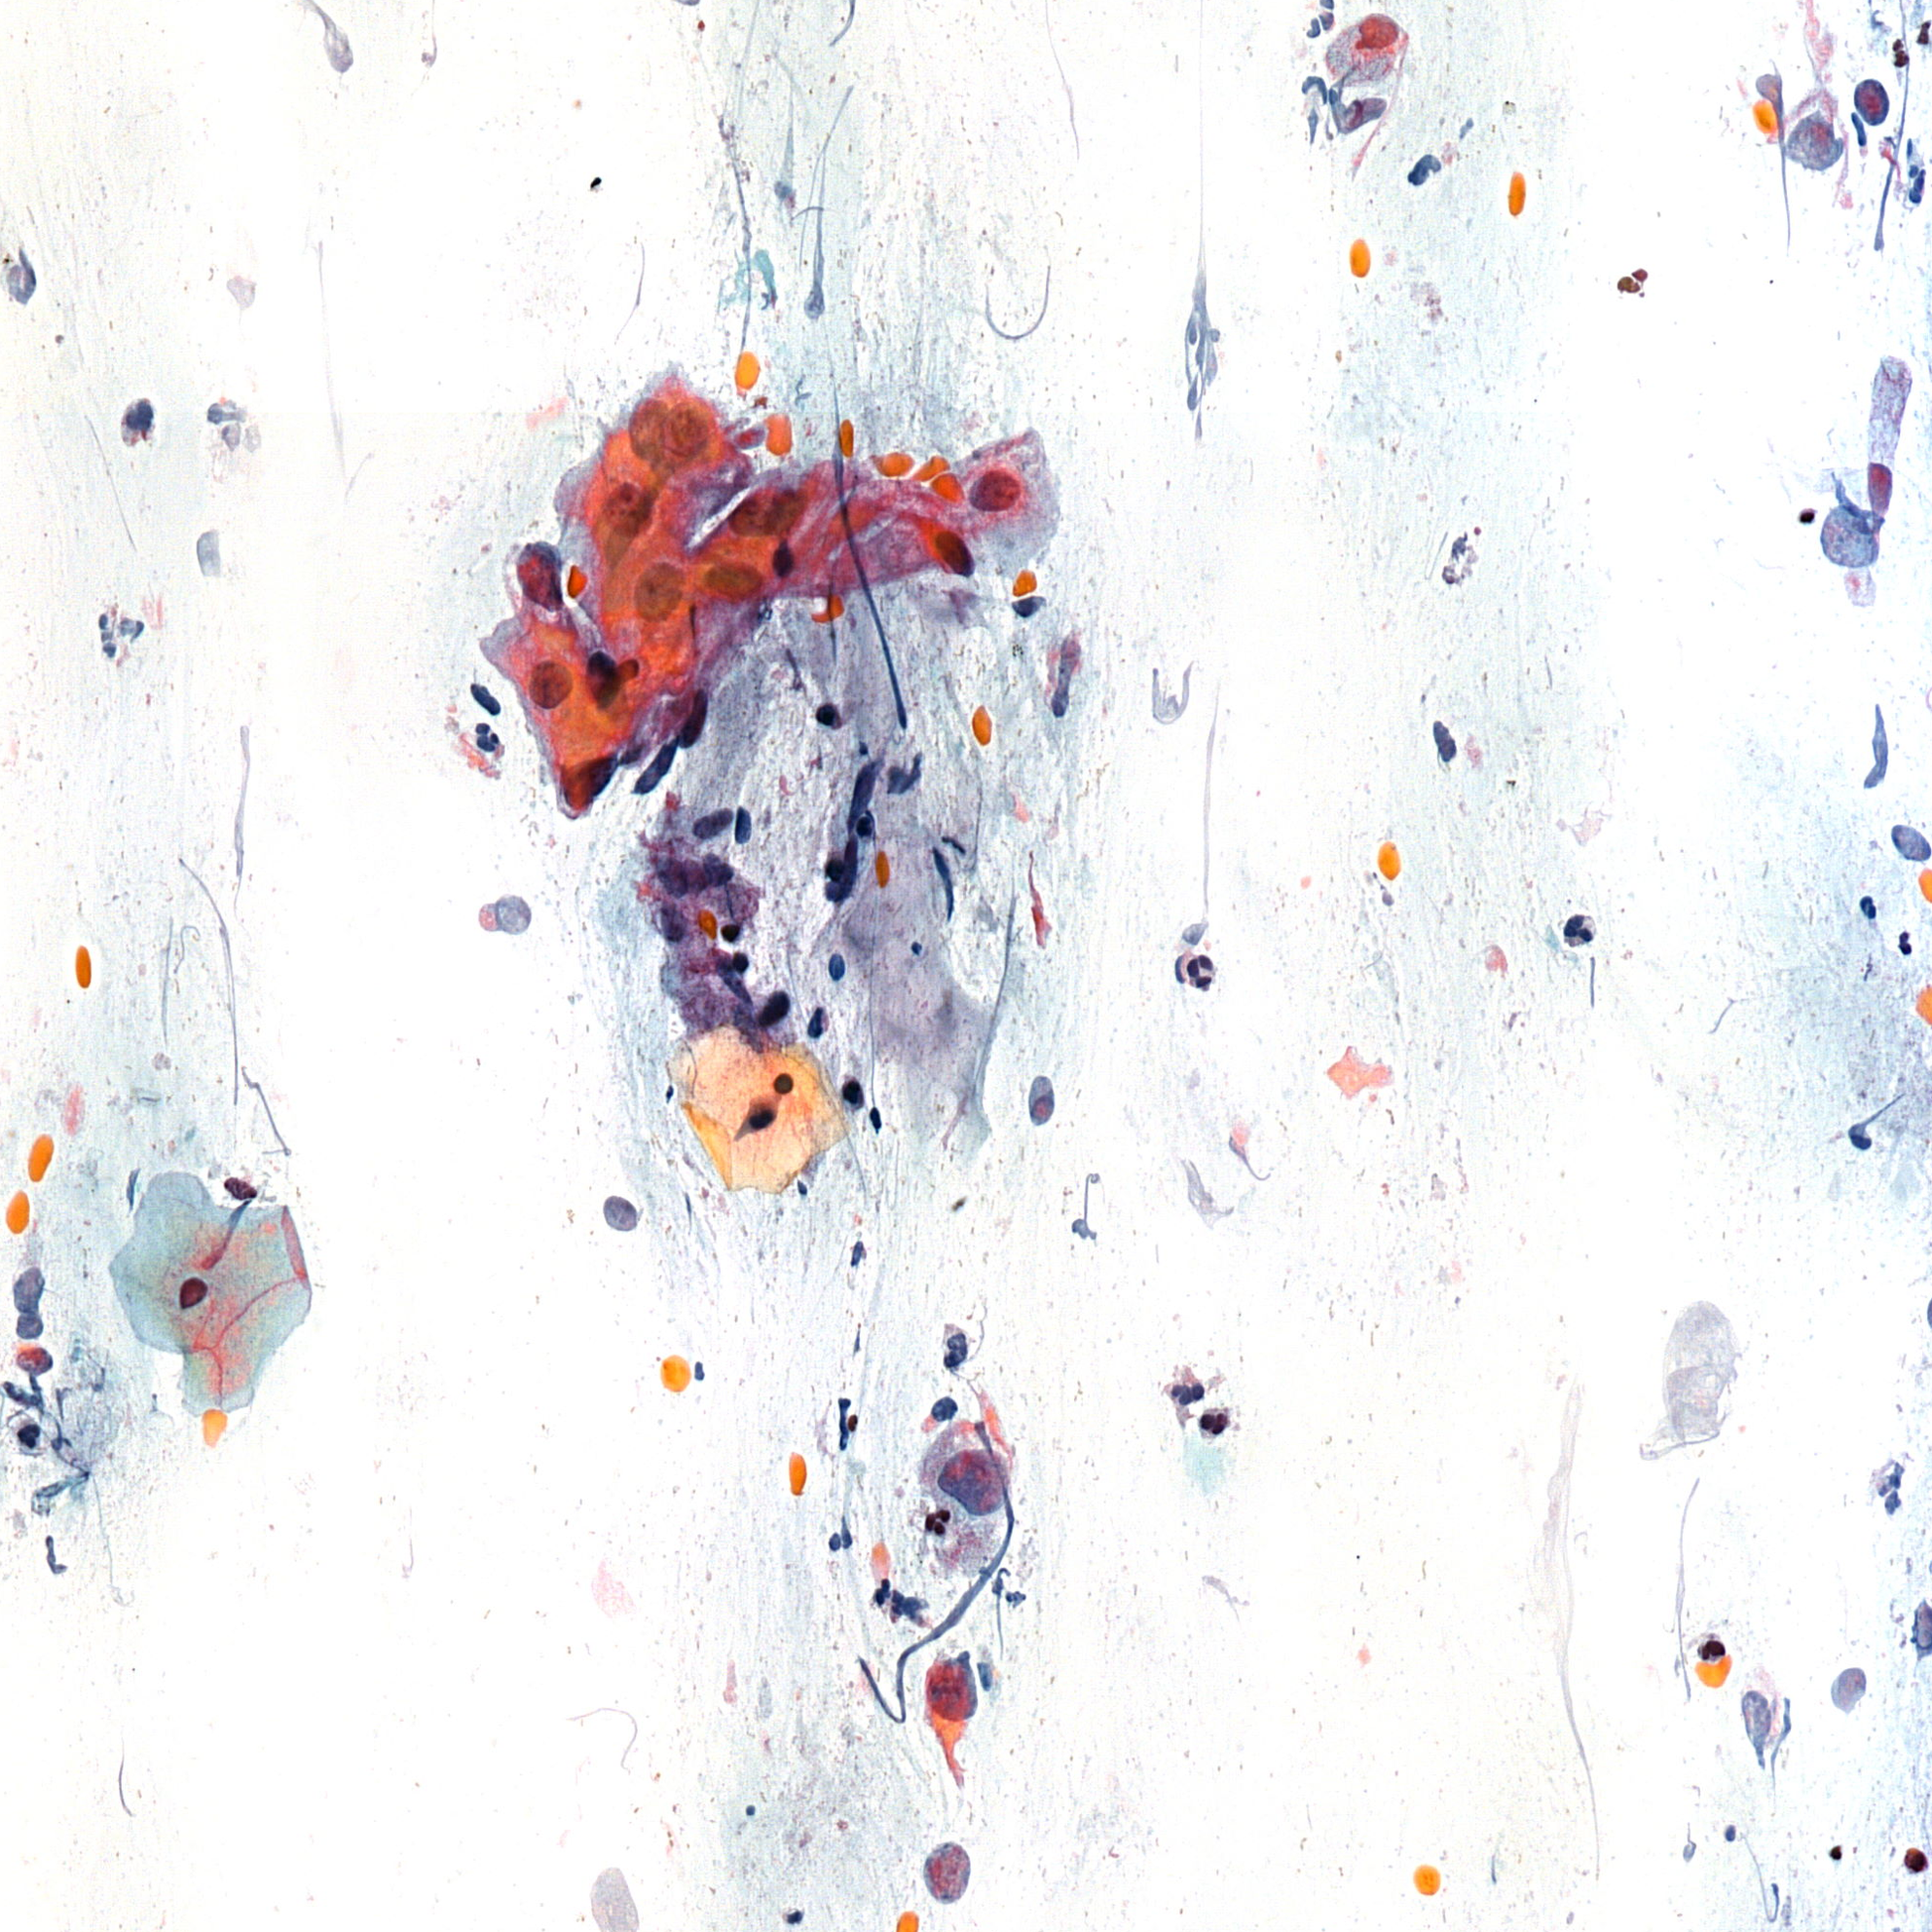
Cervical cytology (conventional smear), Papanicolaou stain.
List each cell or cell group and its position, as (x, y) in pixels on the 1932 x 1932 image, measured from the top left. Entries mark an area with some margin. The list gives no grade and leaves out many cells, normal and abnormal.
1. Epithelial cell abnormality: (652, 464)
2. No epithelial abnormality (NILM): (1002, 506)
3. No epithelial abnormality (NILM): (840, 526)
4. No epithelial abnormality (NILM): (210, 1289)